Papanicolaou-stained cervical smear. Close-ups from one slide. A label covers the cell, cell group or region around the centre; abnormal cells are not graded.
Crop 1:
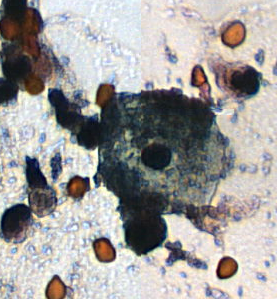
Interpretation: unsuitable for assessment.
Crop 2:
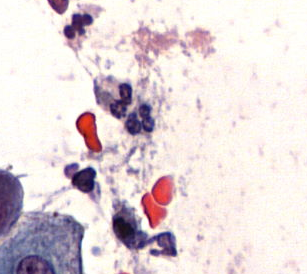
Seen here: unsuitable for assessment.
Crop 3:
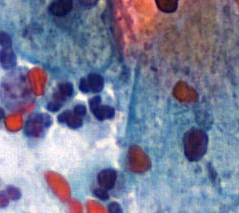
Read as unsuitable for assessment.
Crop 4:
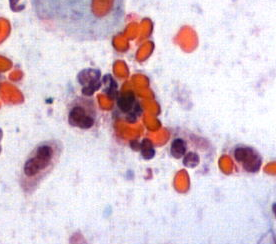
Unsuitable for assessment.